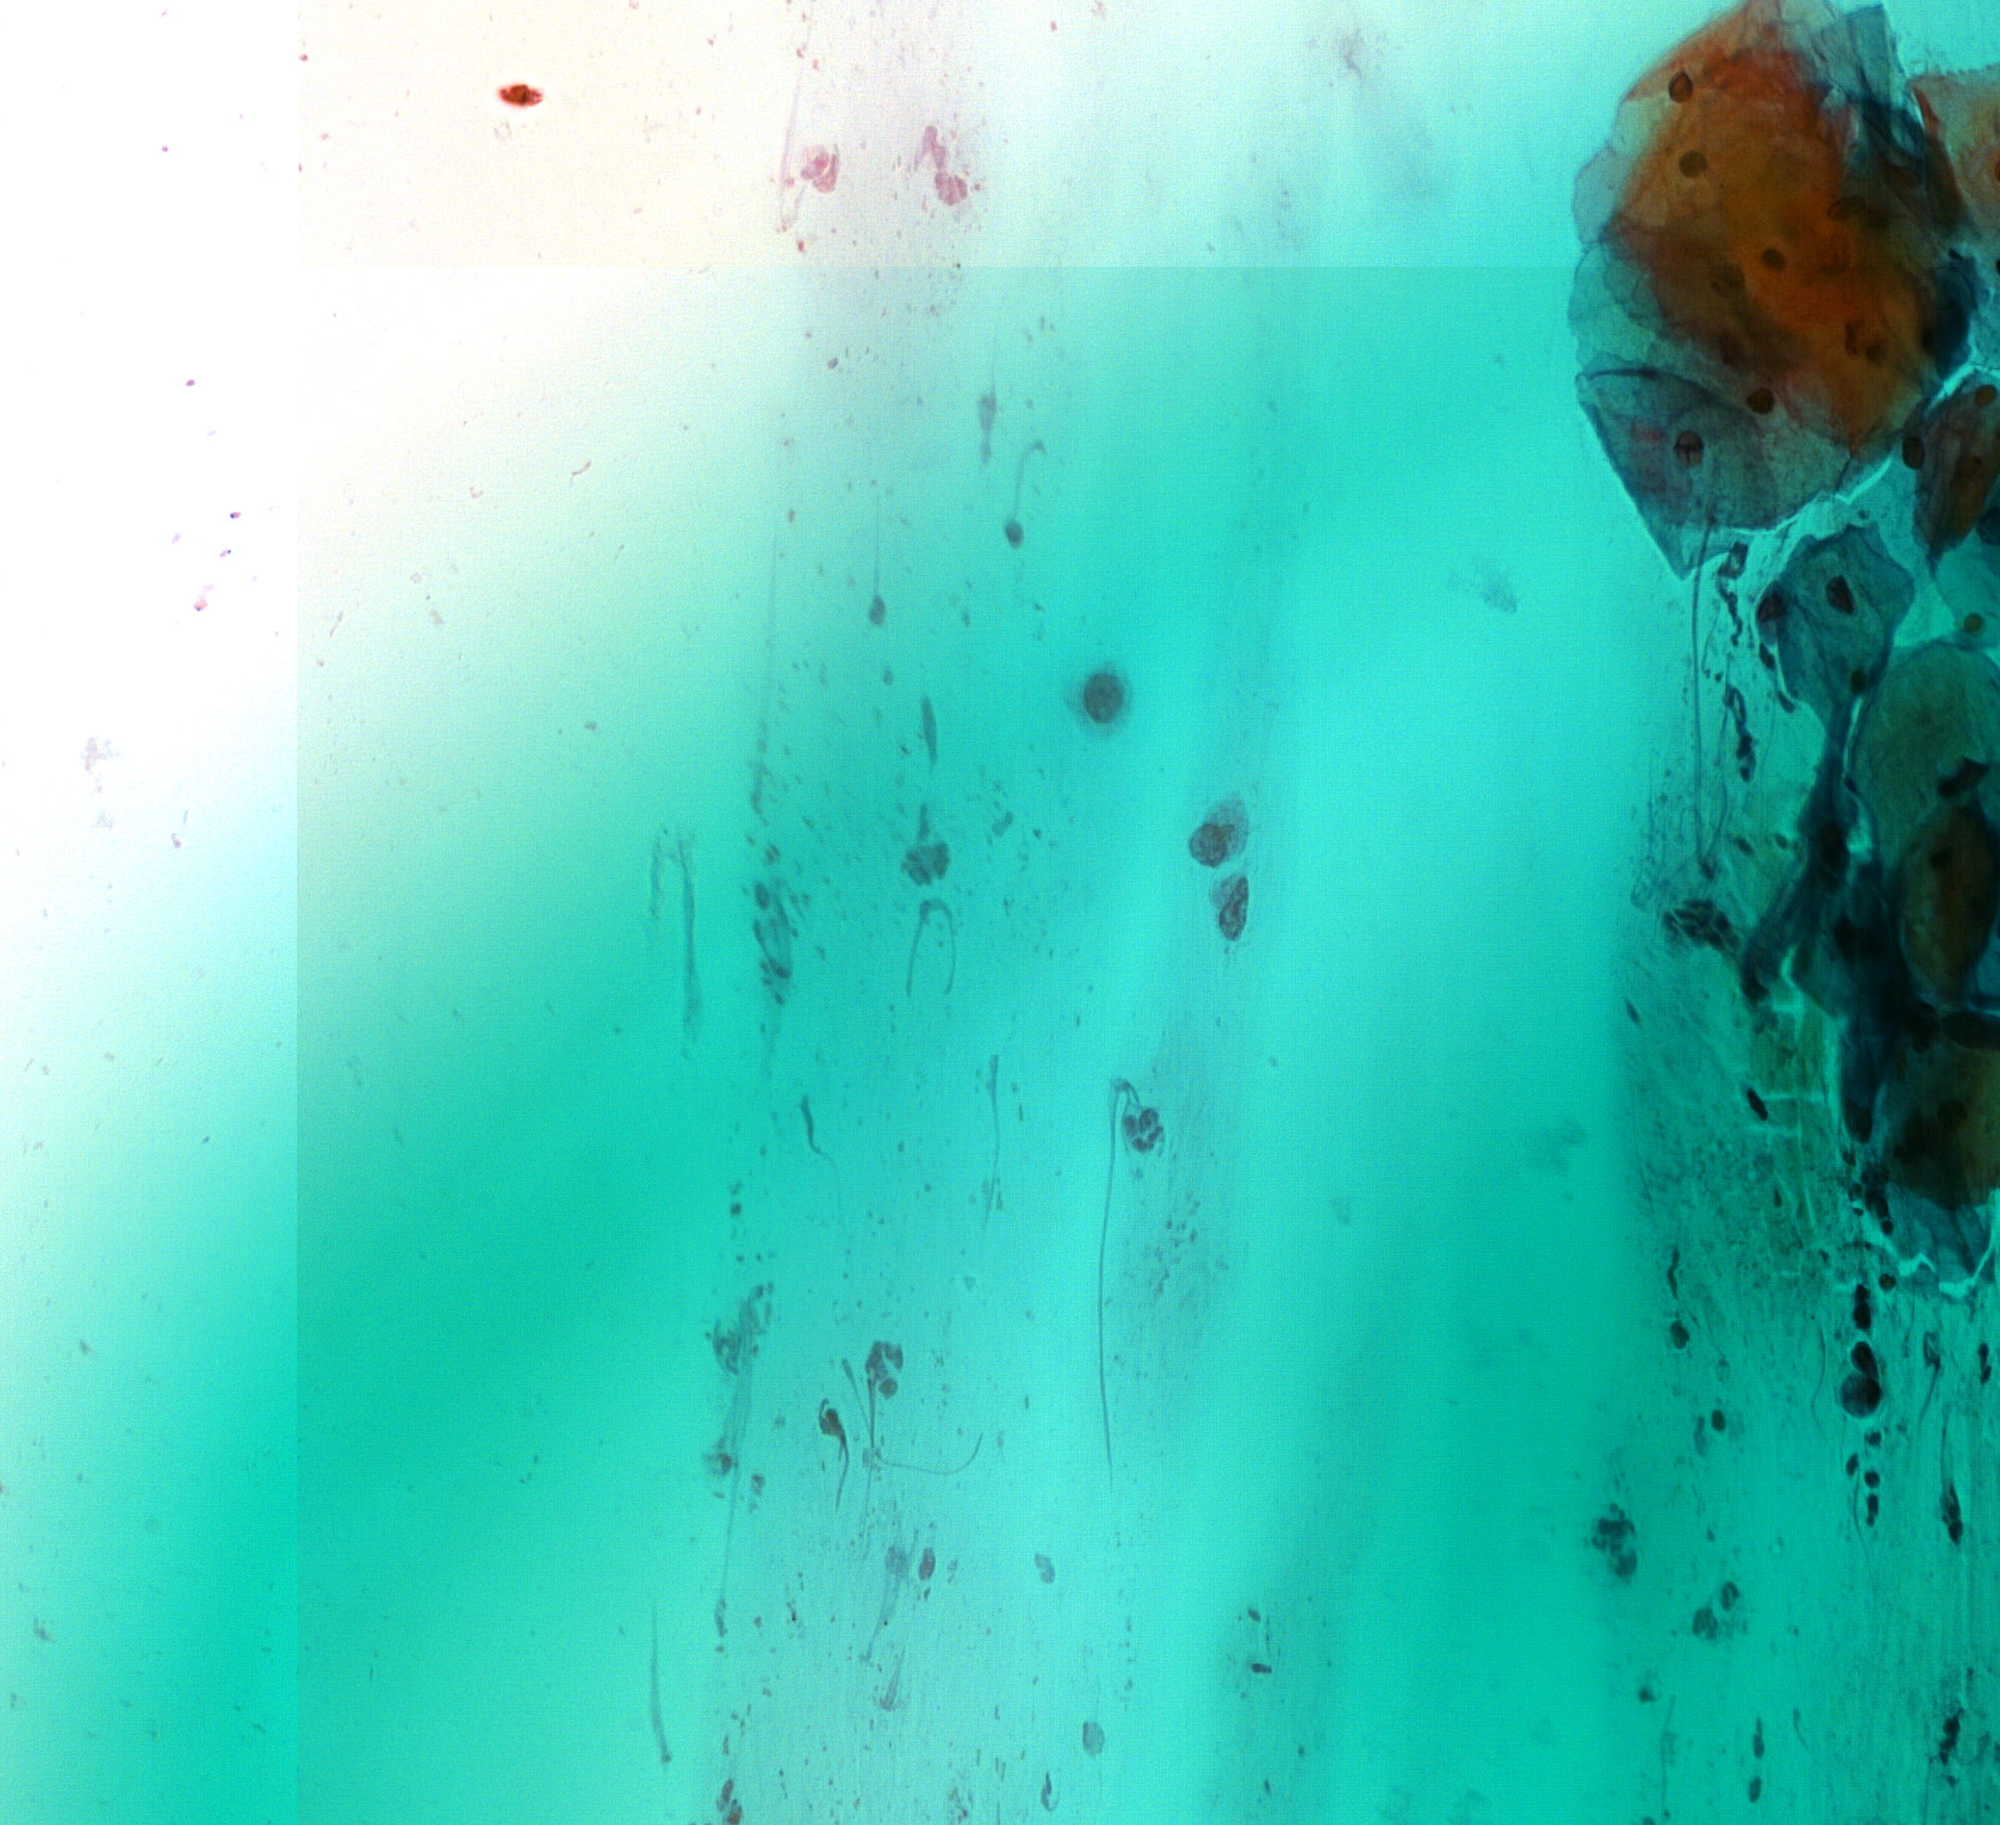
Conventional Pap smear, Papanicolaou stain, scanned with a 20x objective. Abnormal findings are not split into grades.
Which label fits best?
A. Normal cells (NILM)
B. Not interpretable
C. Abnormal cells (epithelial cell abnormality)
B. Not interpretable